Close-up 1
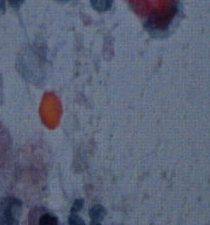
Conventional Pap smear, Papanicolaou stain, scanned with a 20x objective.
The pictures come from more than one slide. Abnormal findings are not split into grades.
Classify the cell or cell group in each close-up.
Read as unsuitable for assessment.
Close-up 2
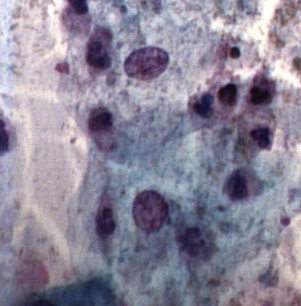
Seen here: no epithelial abnormality (NILM).
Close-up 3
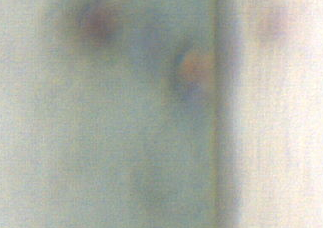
Interpretation: unsuitable for assessment.
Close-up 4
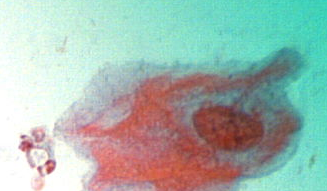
Classified as epithelial cell abnormality.
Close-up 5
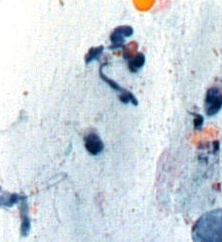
Unsuitable for assessment.
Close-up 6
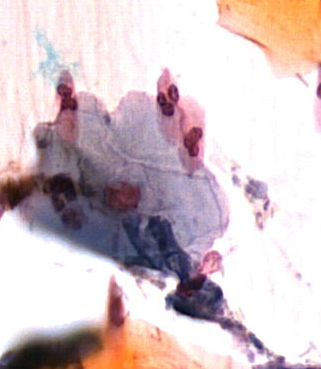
Seen here: no epithelial abnormality (NILM).
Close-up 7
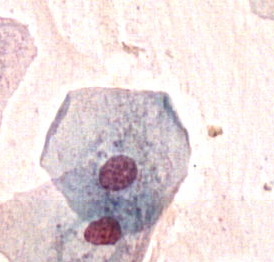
Classified as no epithelial abnormality (NILM).
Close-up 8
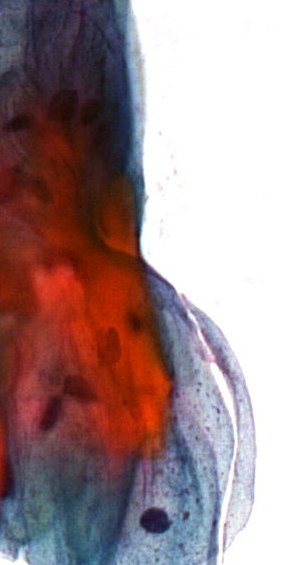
Unsuitable for assessment.